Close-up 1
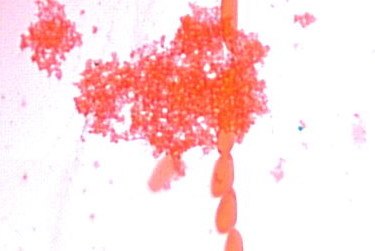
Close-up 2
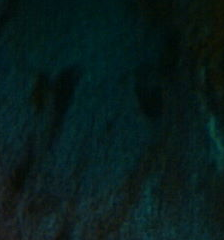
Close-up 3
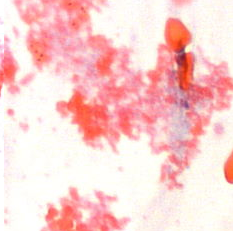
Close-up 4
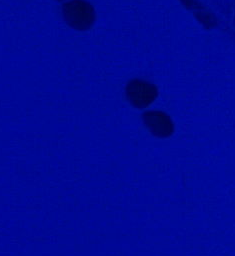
Cervical cytology (conventional smear), Papanicolaou stain.
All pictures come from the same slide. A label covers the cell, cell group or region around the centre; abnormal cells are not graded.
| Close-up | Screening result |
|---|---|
| 1 | not suitable for evaluation |
| 2 | not suitable for evaluation |
| 3 | not suitable for evaluation |
| 4 | not suitable for evaluation |